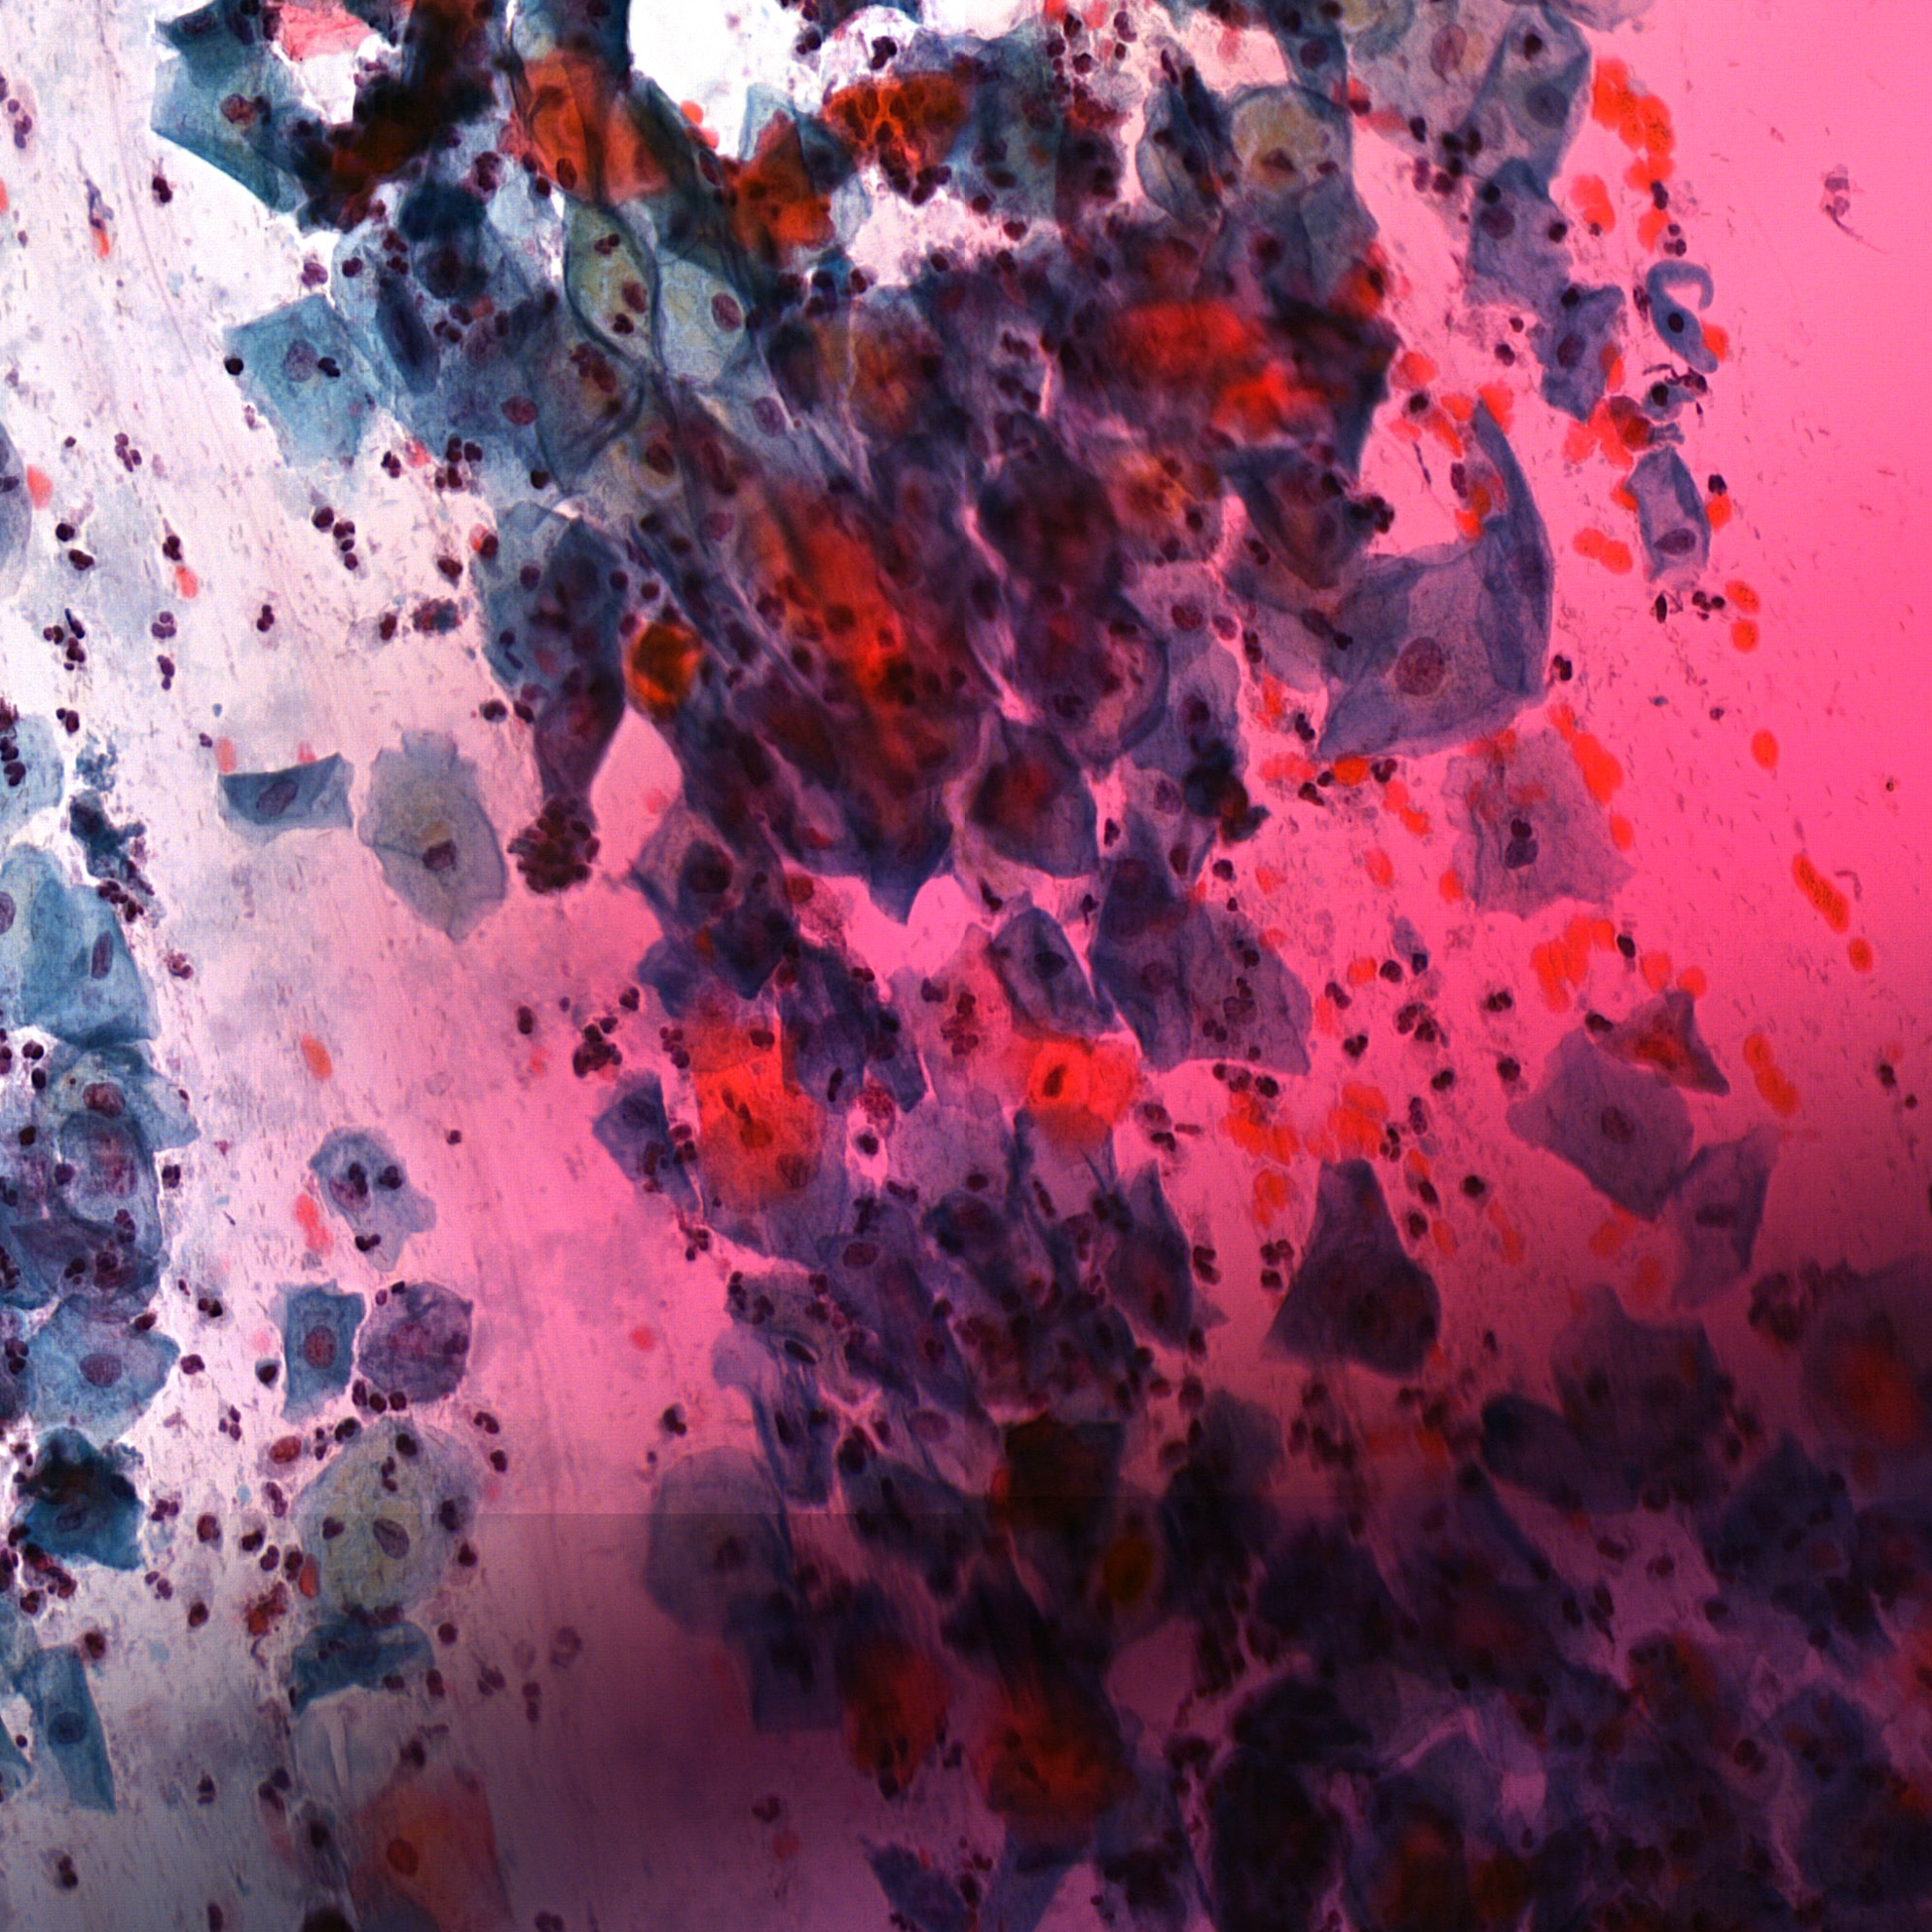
Digitized Pap smear, conventional preparation.
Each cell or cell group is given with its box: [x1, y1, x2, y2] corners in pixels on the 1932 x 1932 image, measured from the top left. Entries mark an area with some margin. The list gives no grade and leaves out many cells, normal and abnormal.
No epithelial abnormality (NILM) at [0, 1223, 255, 1521]